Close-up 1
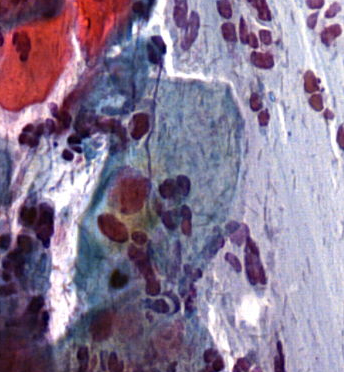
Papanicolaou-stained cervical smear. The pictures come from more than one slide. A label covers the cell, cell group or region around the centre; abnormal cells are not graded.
Read as negative for intraepithelial lesion or malignancy (NILM).
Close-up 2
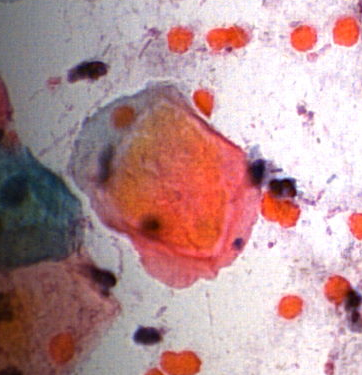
Seen here: negative for intraepithelial lesion or malignancy (NILM).
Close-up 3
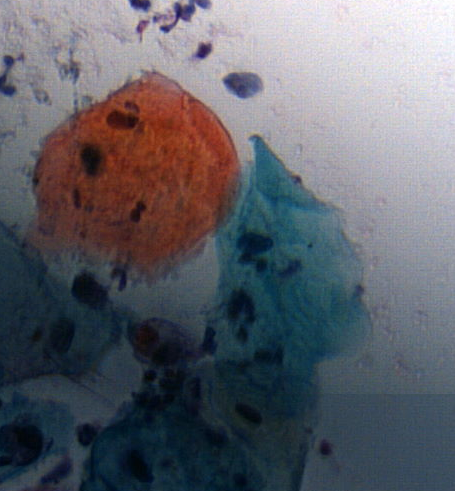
Read as not interpretable.
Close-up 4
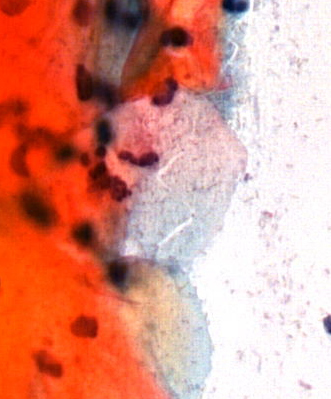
Seen here: not interpretable.